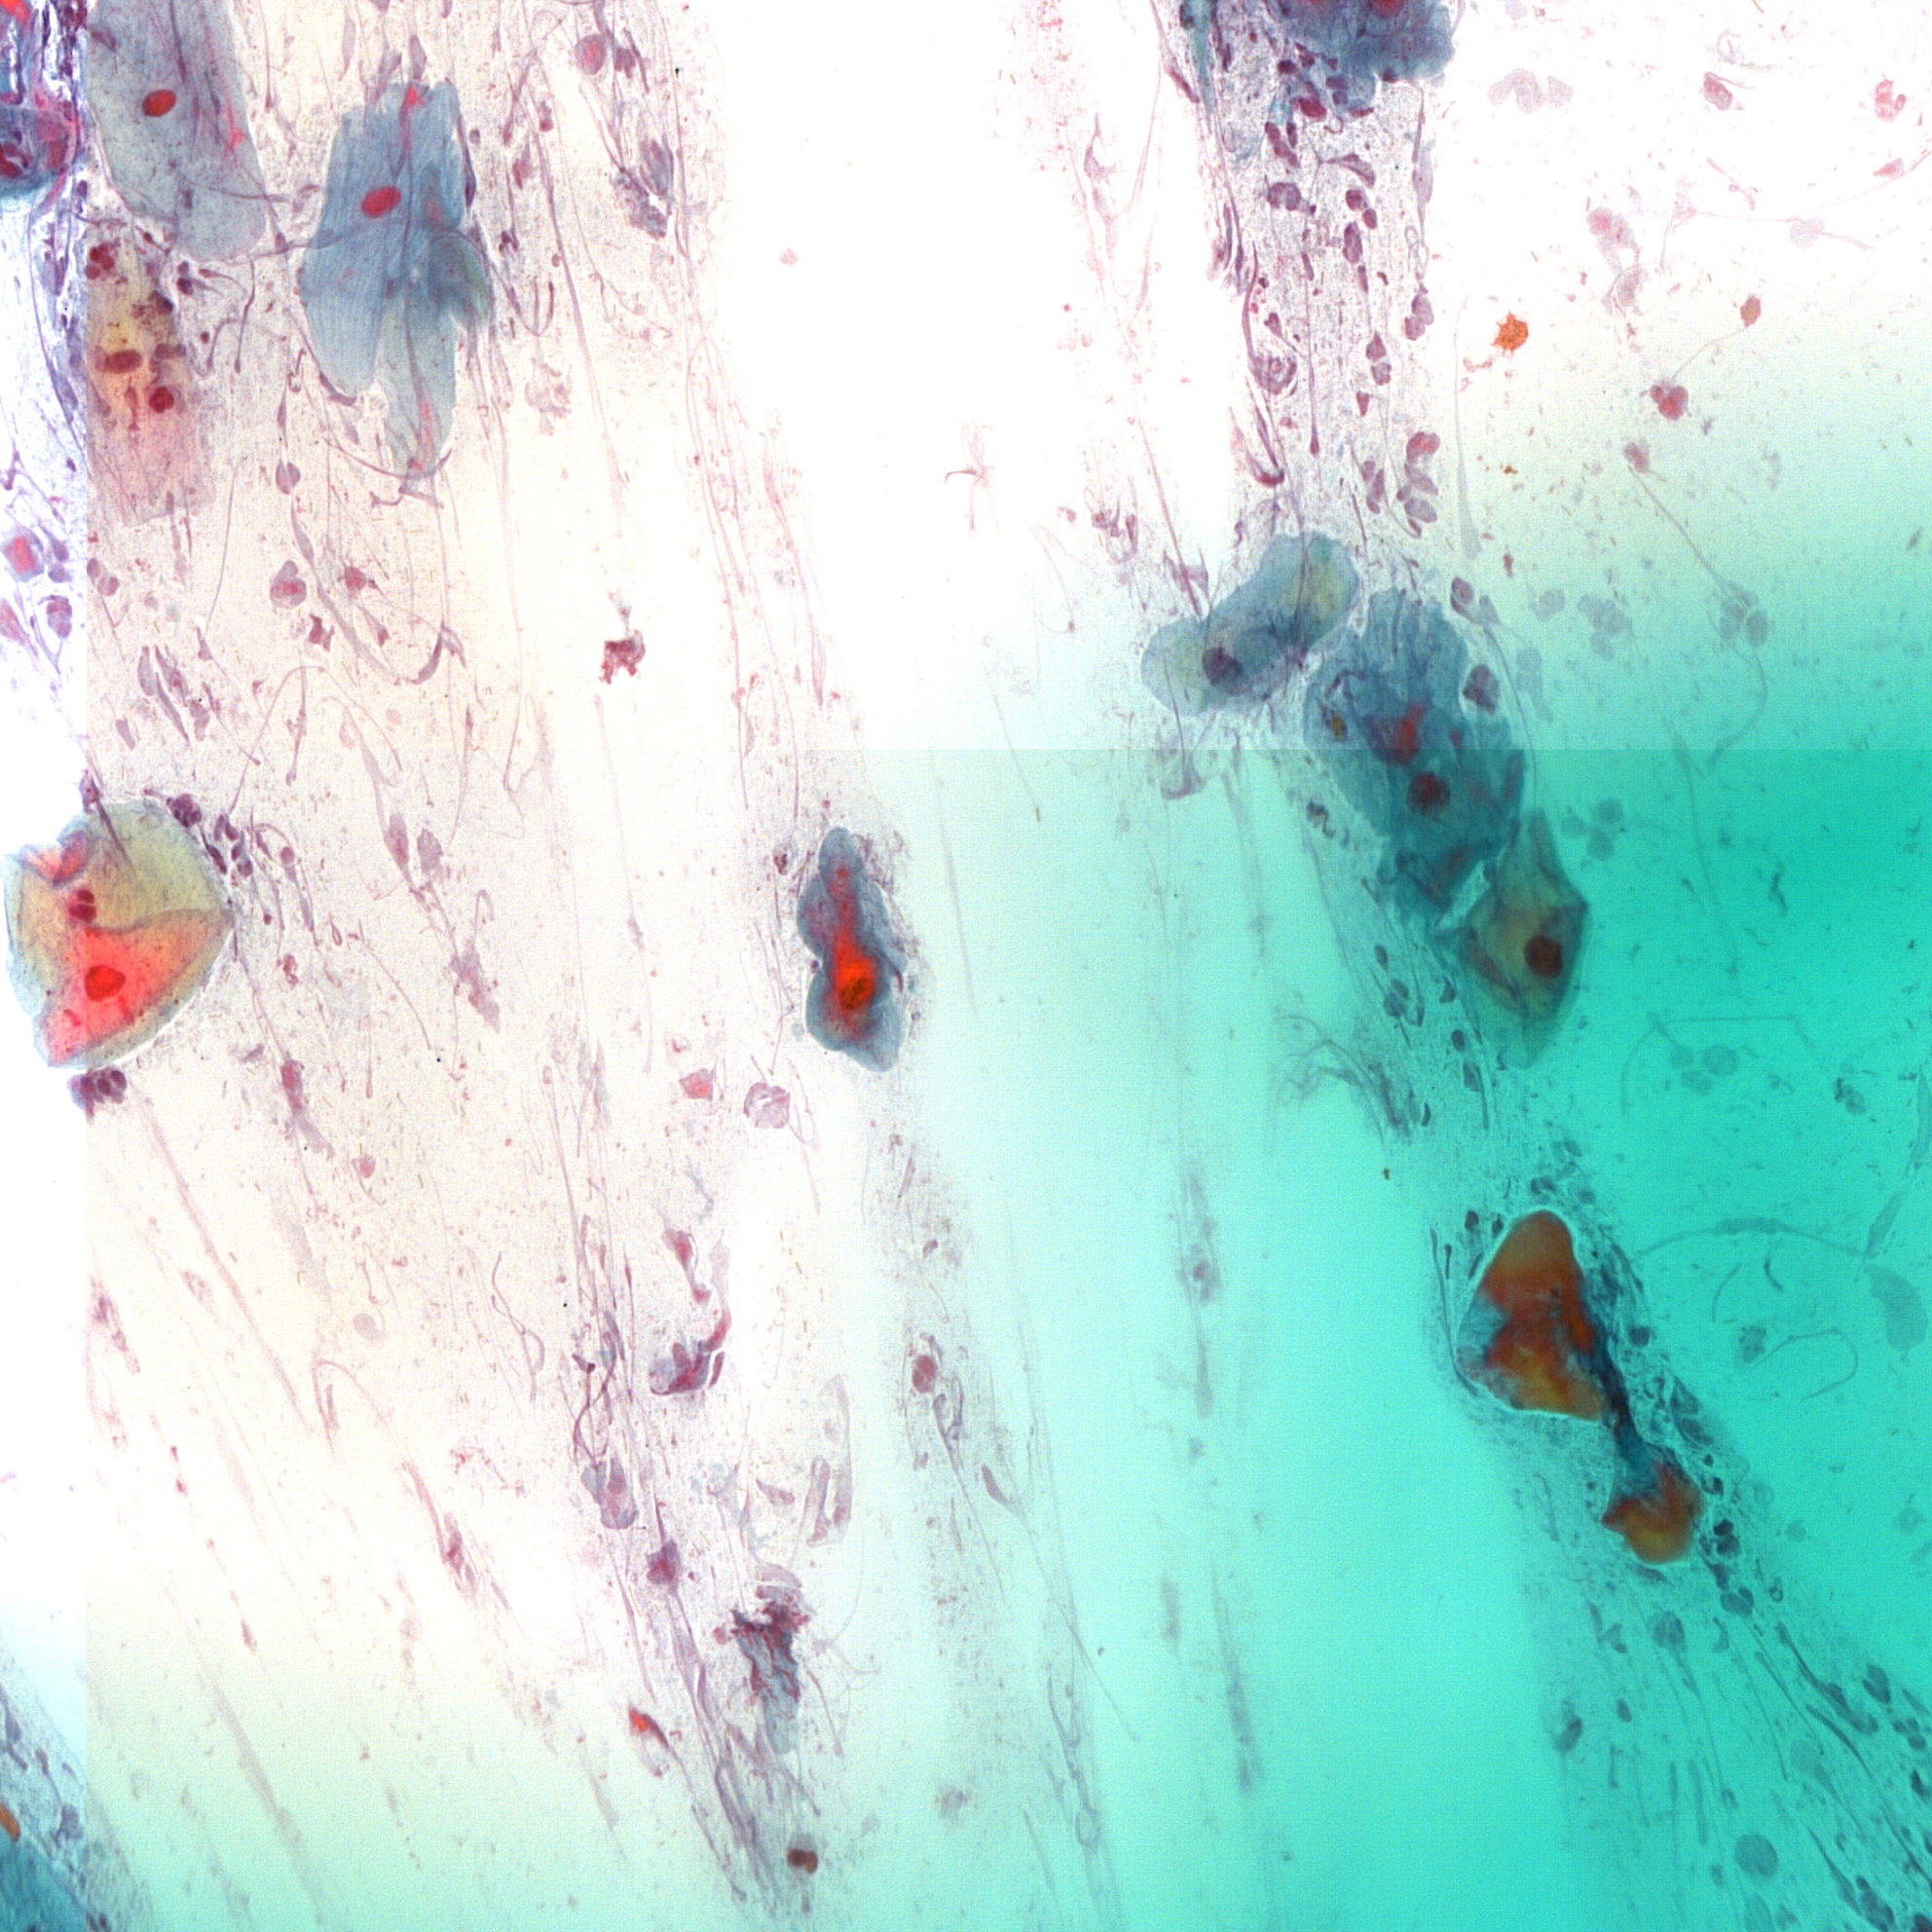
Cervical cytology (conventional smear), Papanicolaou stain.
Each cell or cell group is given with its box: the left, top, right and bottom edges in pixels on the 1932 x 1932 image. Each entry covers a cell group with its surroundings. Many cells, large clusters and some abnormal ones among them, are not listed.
Epithelial cell abnormality at left=1061, top=450, right=1449, bottom=799
Epithelial cell abnormality at left=0, top=721, right=315, bottom=1086